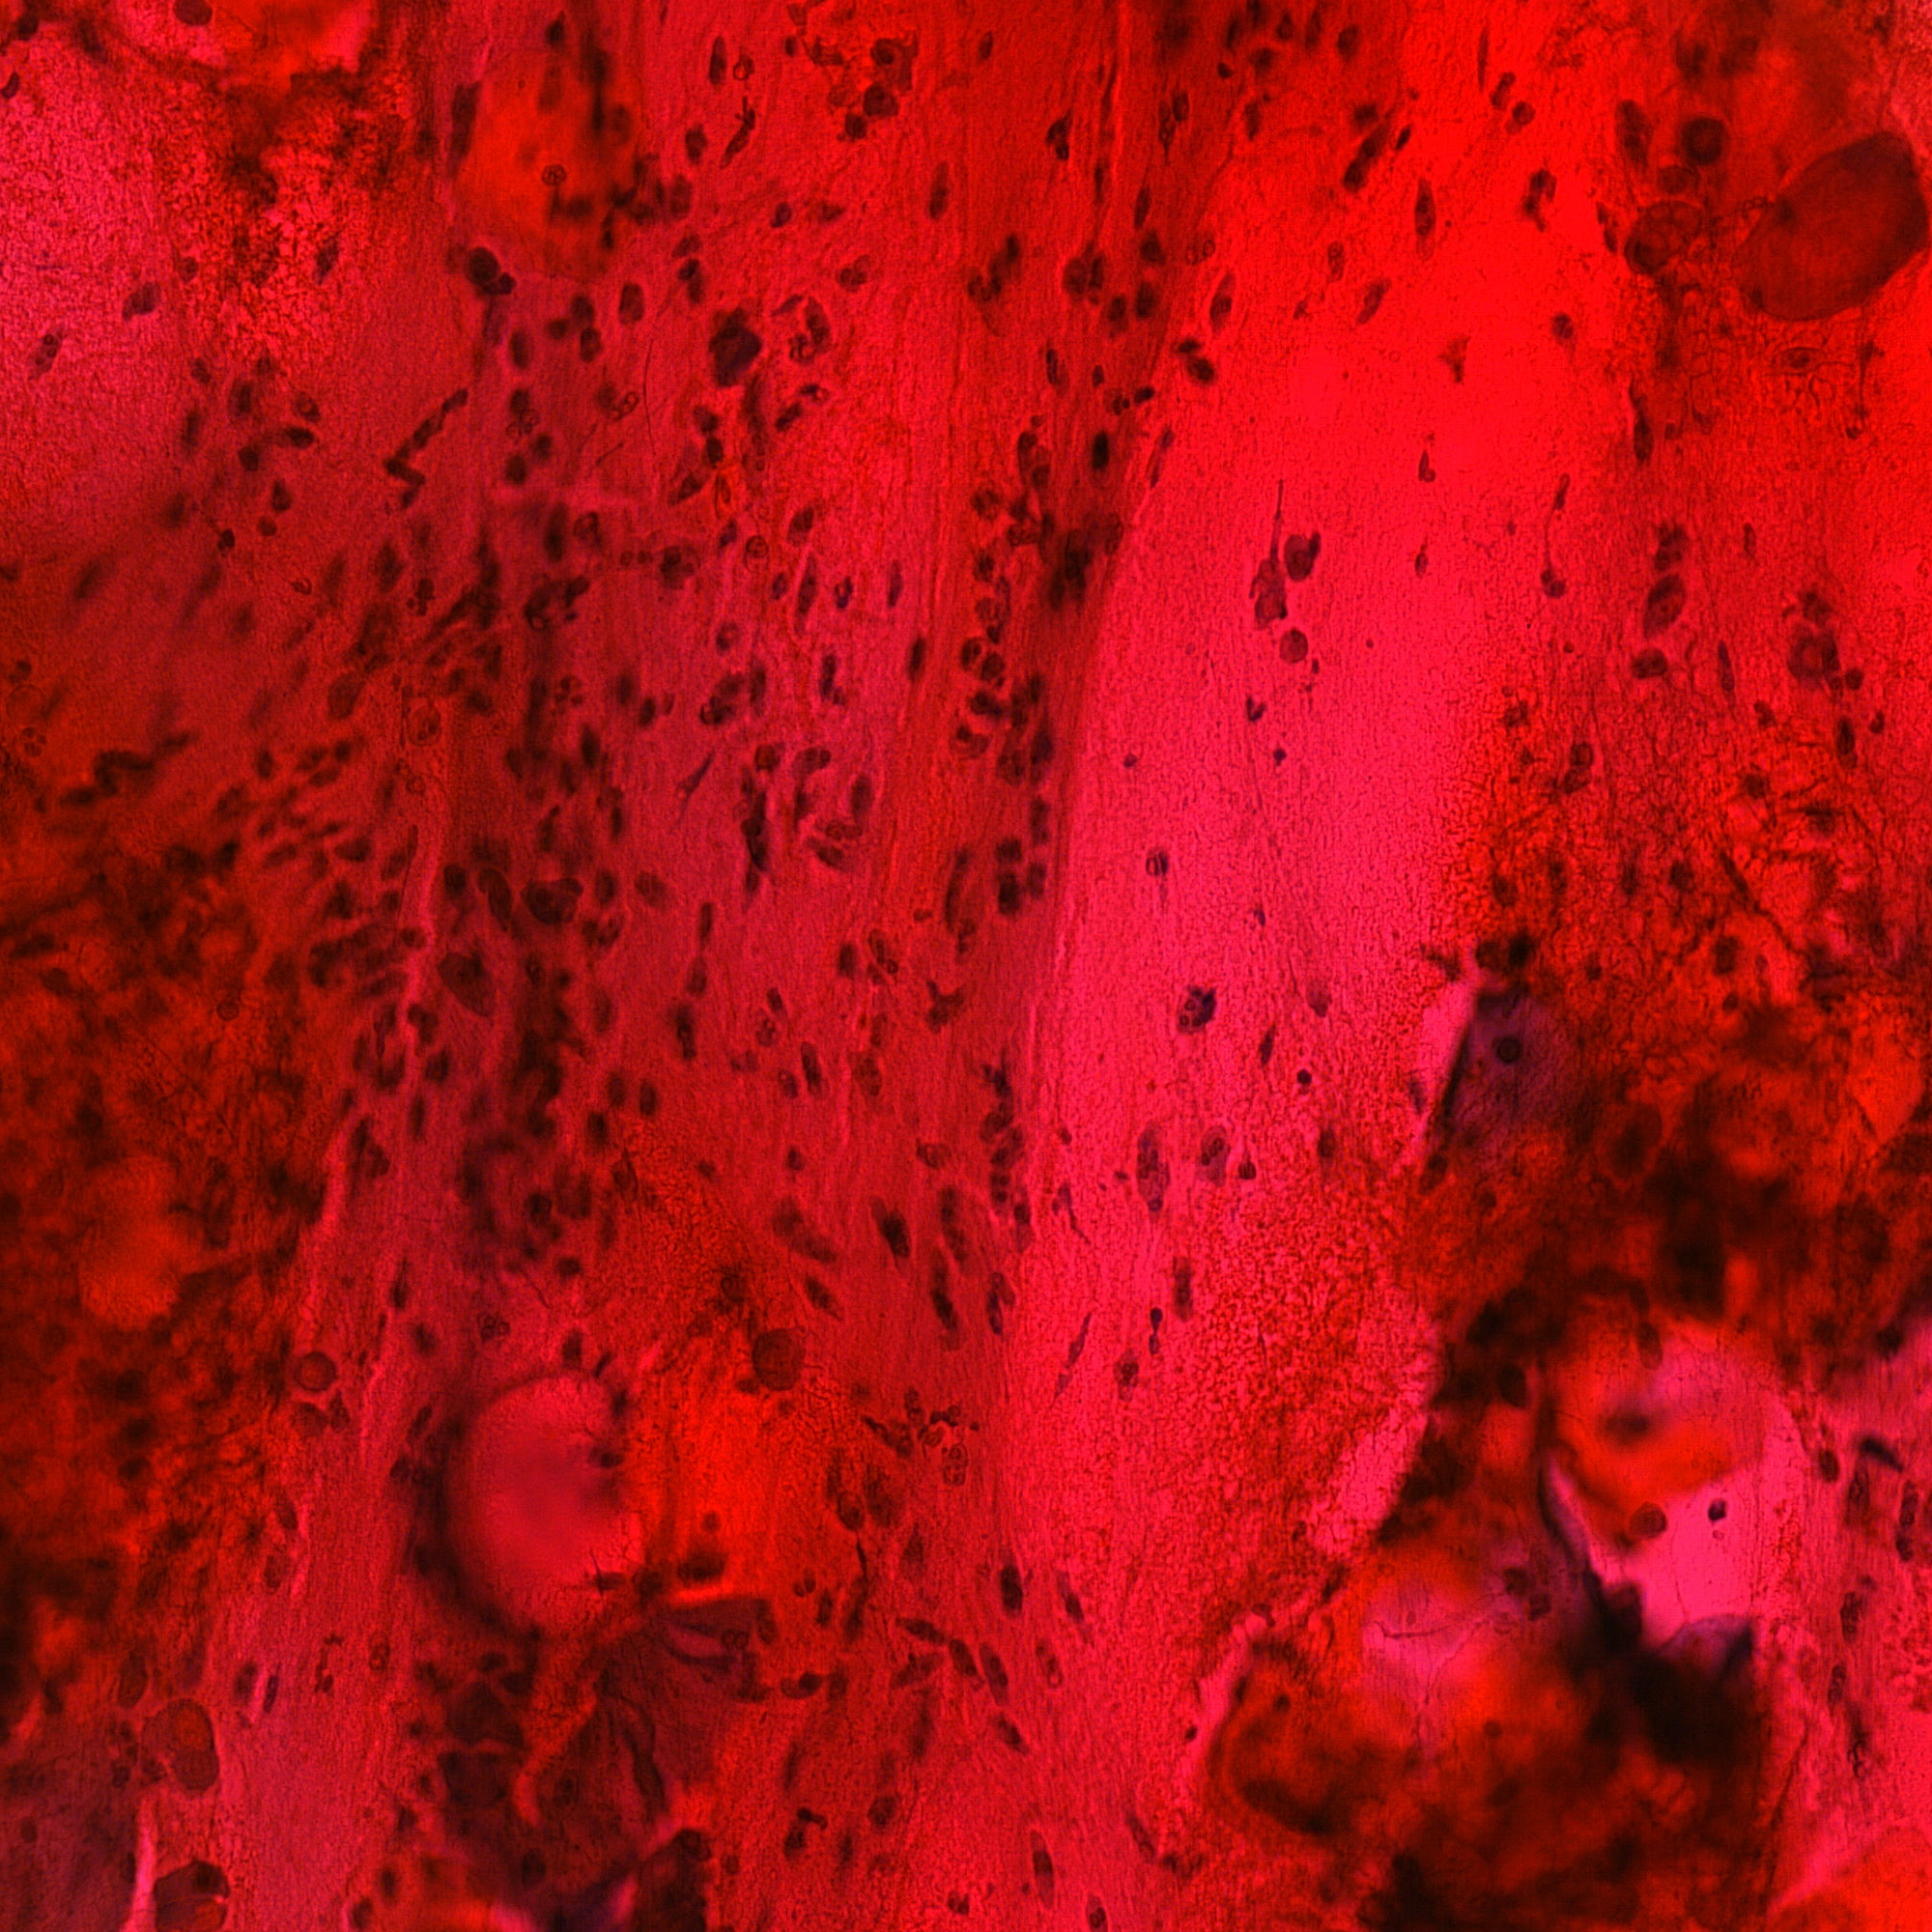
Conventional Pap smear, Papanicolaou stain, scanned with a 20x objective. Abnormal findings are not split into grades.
Screening result: not suitable for evaluation